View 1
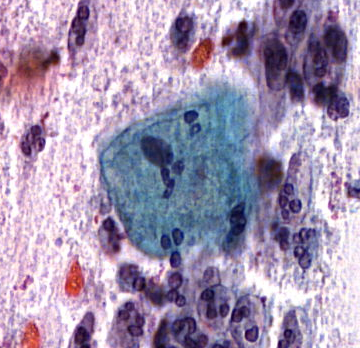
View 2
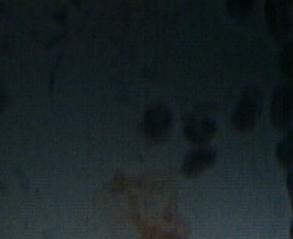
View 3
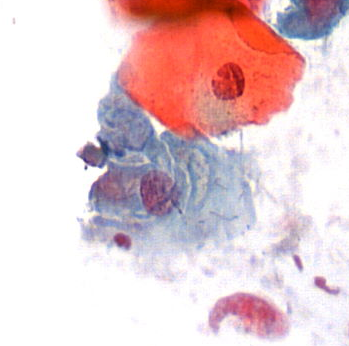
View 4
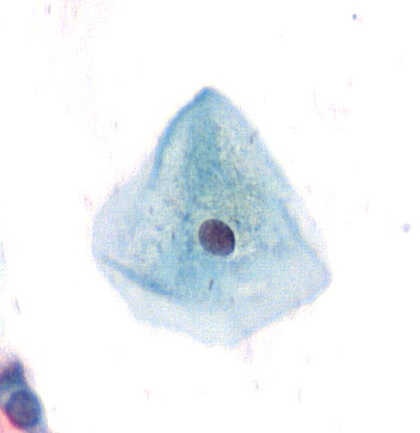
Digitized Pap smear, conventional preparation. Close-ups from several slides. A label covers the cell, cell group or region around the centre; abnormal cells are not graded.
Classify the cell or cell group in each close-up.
View 1: no epithelial abnormality (NILM)
View 2: not suitable for evaluation
View 3: no epithelial abnormality (NILM)
View 4: no epithelial abnormality (NILM)